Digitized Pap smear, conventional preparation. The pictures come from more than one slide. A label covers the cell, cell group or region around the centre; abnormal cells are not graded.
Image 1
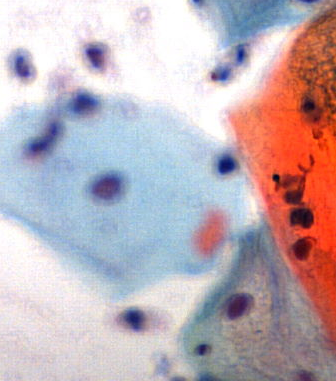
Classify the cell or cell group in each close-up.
Classified as unsuitable for assessment.
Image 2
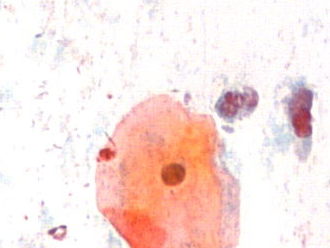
Interpretation: negative for intraepithelial lesion or malignancy (NILM).
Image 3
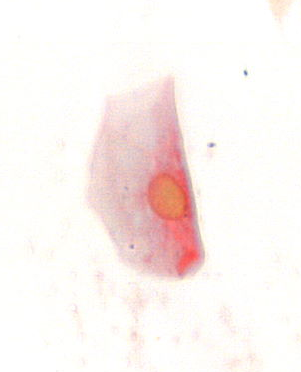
Seen here: negative for intraepithelial lesion or malignancy (NILM).
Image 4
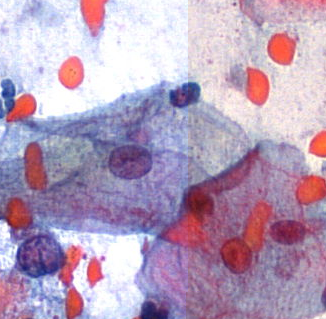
Interpretation: negative for intraepithelial lesion or malignancy (NILM).
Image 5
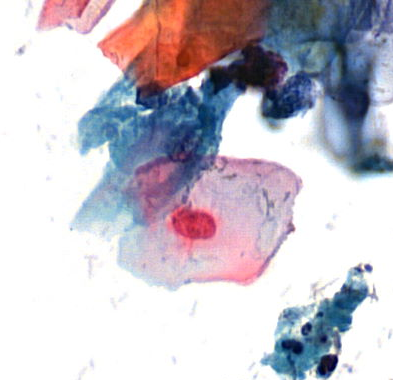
Classified as negative for intraepithelial lesion or malignancy (NILM).
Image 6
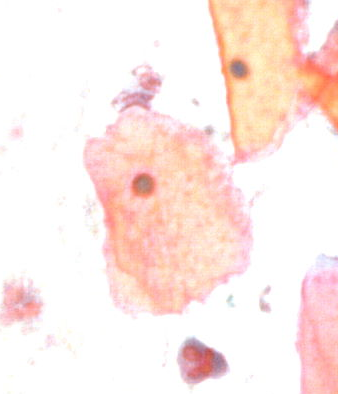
Interpretation: negative for intraepithelial lesion or malignancy (NILM).
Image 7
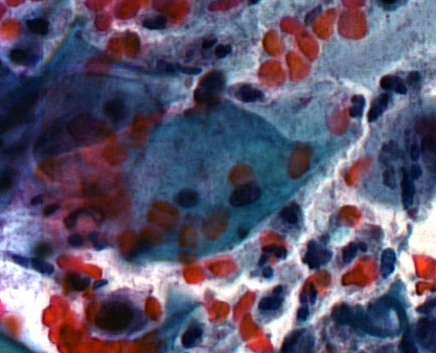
Seen here: negative for intraepithelial lesion or malignancy (NILM).
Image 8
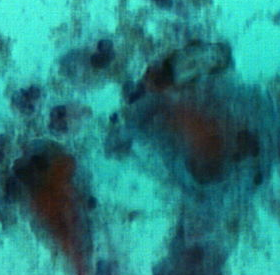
Classified as unsuitable for assessment.